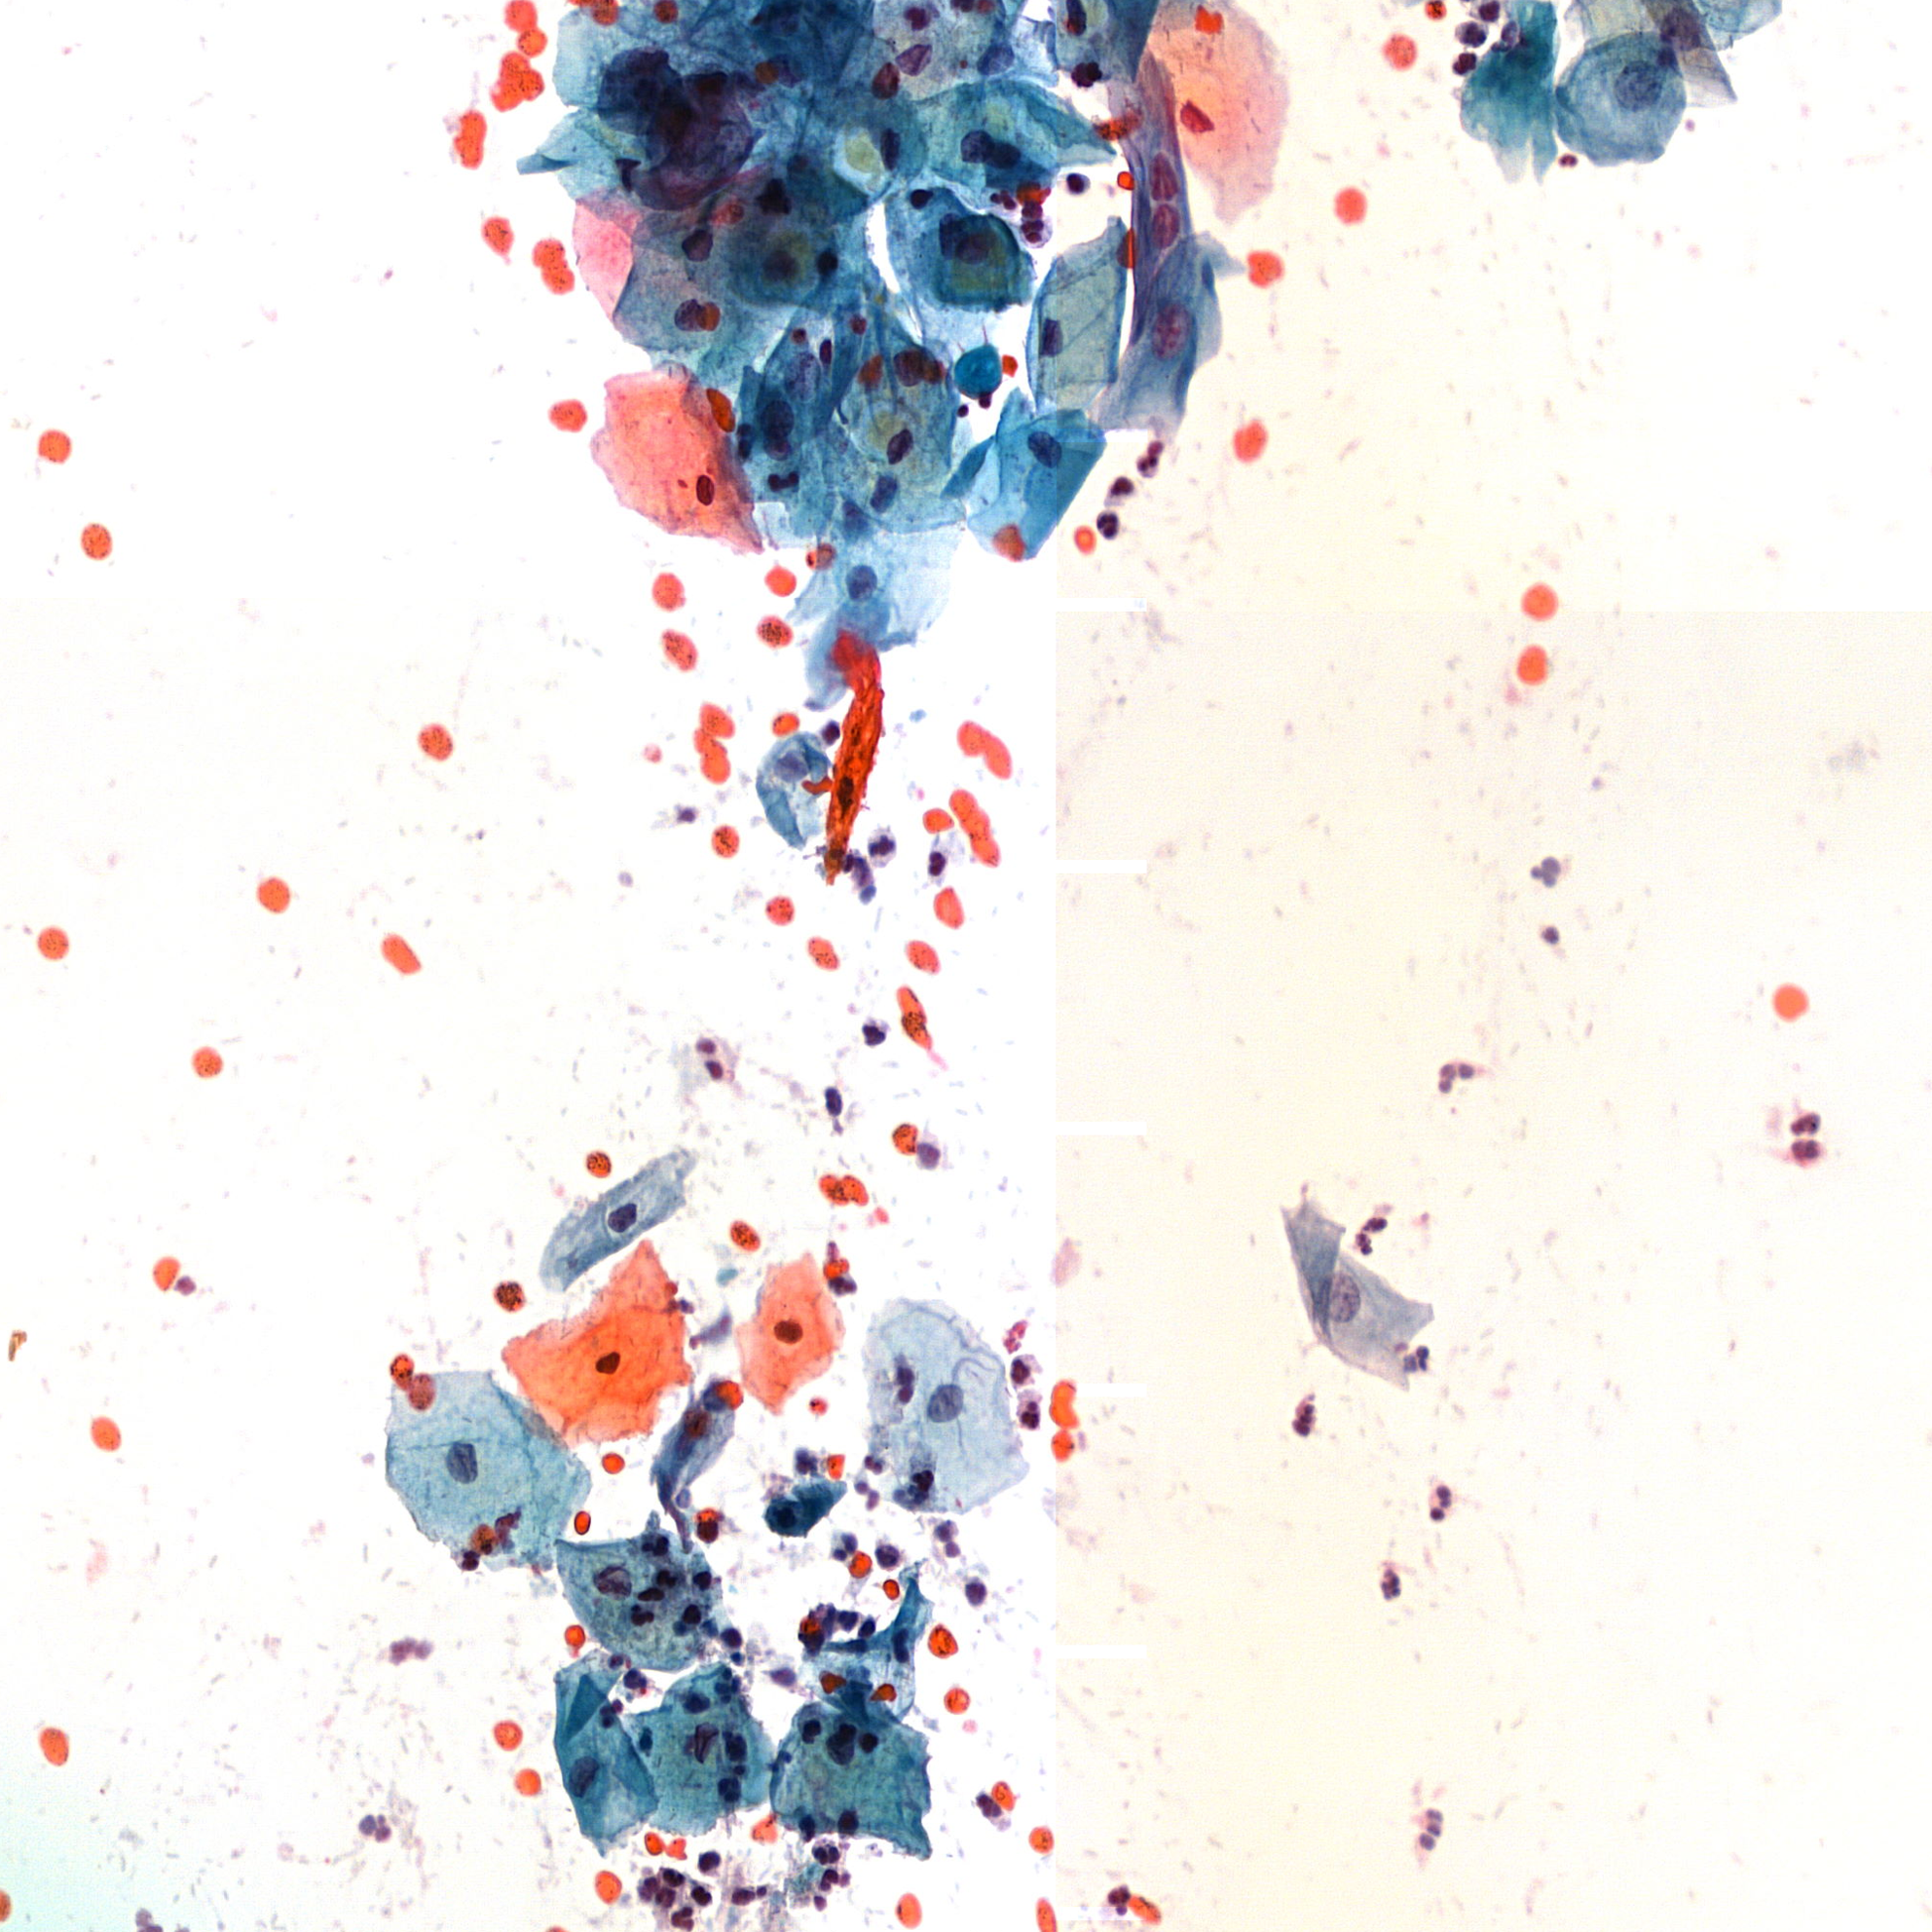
Conventional Pap smear, Papanicolaou stain, scanned with a 20x objective.
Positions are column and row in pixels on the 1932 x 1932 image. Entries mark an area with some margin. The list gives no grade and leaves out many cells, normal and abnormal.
1. Abnormal epithelial cells: column 991, row 10
2. Normal cells (NILM): column 635, row 54
3. Normal cells (NILM): column 1177, row 120
4. Normal cells (NILM): column 676, row 283
5. Abnormal epithelial cells: column 869, row 432
6. Normal cells (NILM): column 873, row 615
7. Normal cells (NILM): column 943, row 1408
8. Normal cells (NILM): column 486, row 1466